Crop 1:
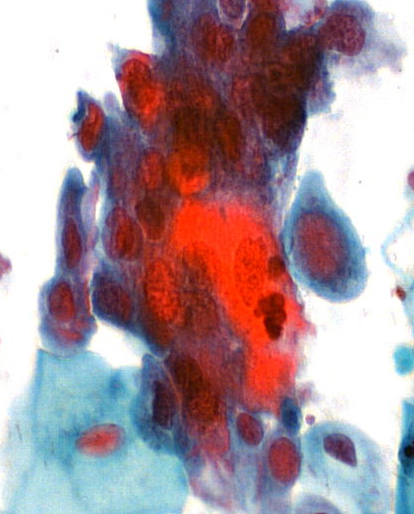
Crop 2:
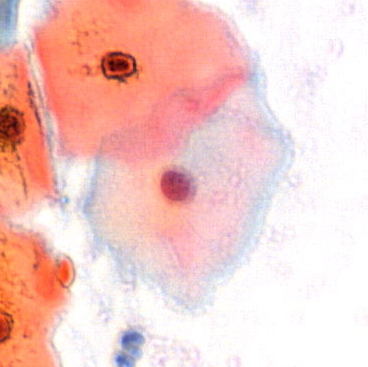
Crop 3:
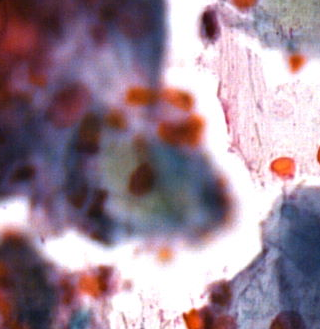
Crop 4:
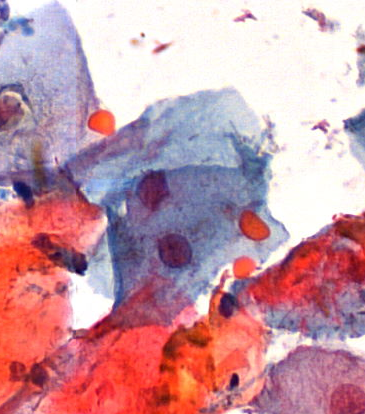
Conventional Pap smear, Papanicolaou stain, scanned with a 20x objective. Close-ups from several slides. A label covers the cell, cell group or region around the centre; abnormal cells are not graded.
Crop 1: abnormal cells (epithelial cell abnormality)
Crop 2: unsuitable for assessment
Crop 3: unsuitable for assessment
Crop 4: normal cells (NILM)